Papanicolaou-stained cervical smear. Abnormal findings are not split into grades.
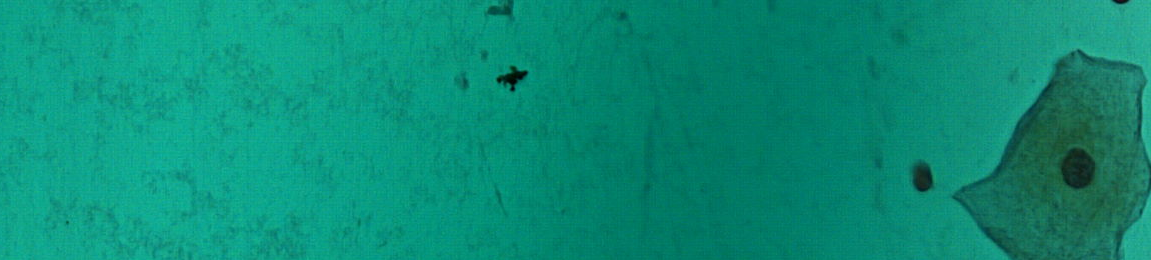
Screening result: not interpretable